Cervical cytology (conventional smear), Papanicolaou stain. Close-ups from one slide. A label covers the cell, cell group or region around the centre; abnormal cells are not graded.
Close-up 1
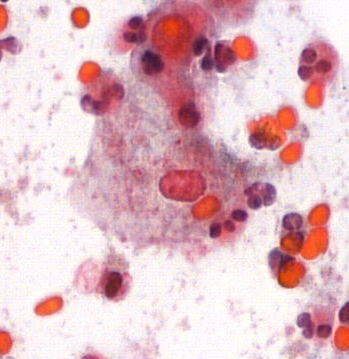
Abnormal epithelial cells.
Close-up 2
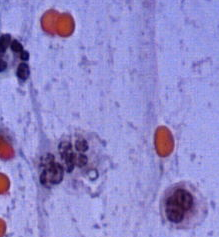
Not interpretable.
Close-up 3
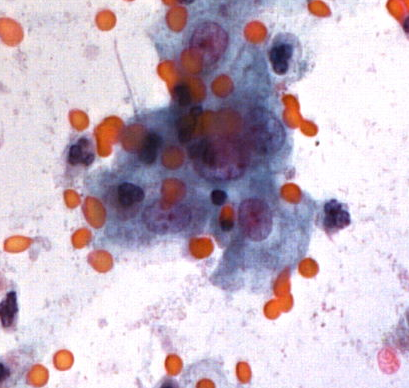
Seen here: abnormal epithelial cells.
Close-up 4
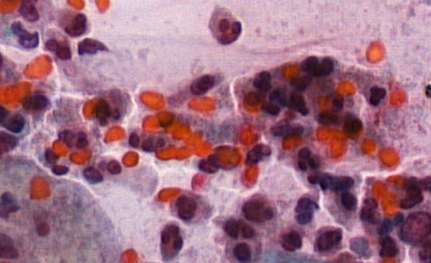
Not interpretable.
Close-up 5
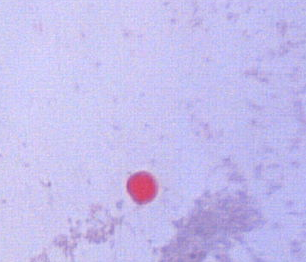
Not interpretable.